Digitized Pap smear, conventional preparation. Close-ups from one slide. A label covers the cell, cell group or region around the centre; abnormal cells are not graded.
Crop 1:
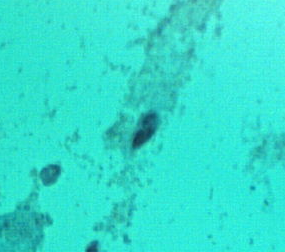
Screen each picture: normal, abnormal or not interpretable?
Interpretation: not interpretable.
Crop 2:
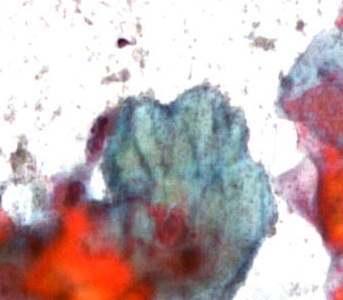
Not interpretable.
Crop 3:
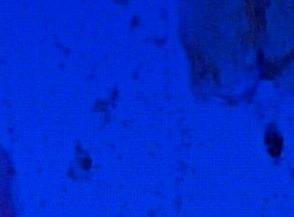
Not interpretable.
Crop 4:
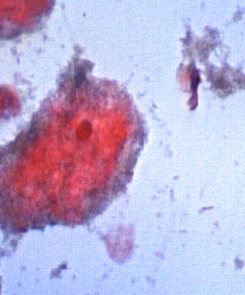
Classified as no epithelial abnormality (NILM).
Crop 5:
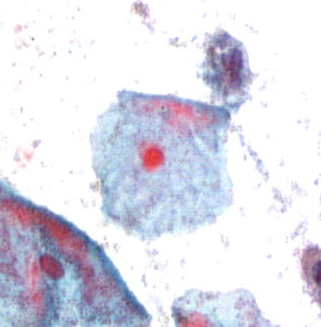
Seen here: no epithelial abnormality (NILM).
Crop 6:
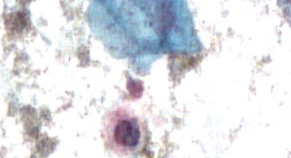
Seen here: not interpretable.